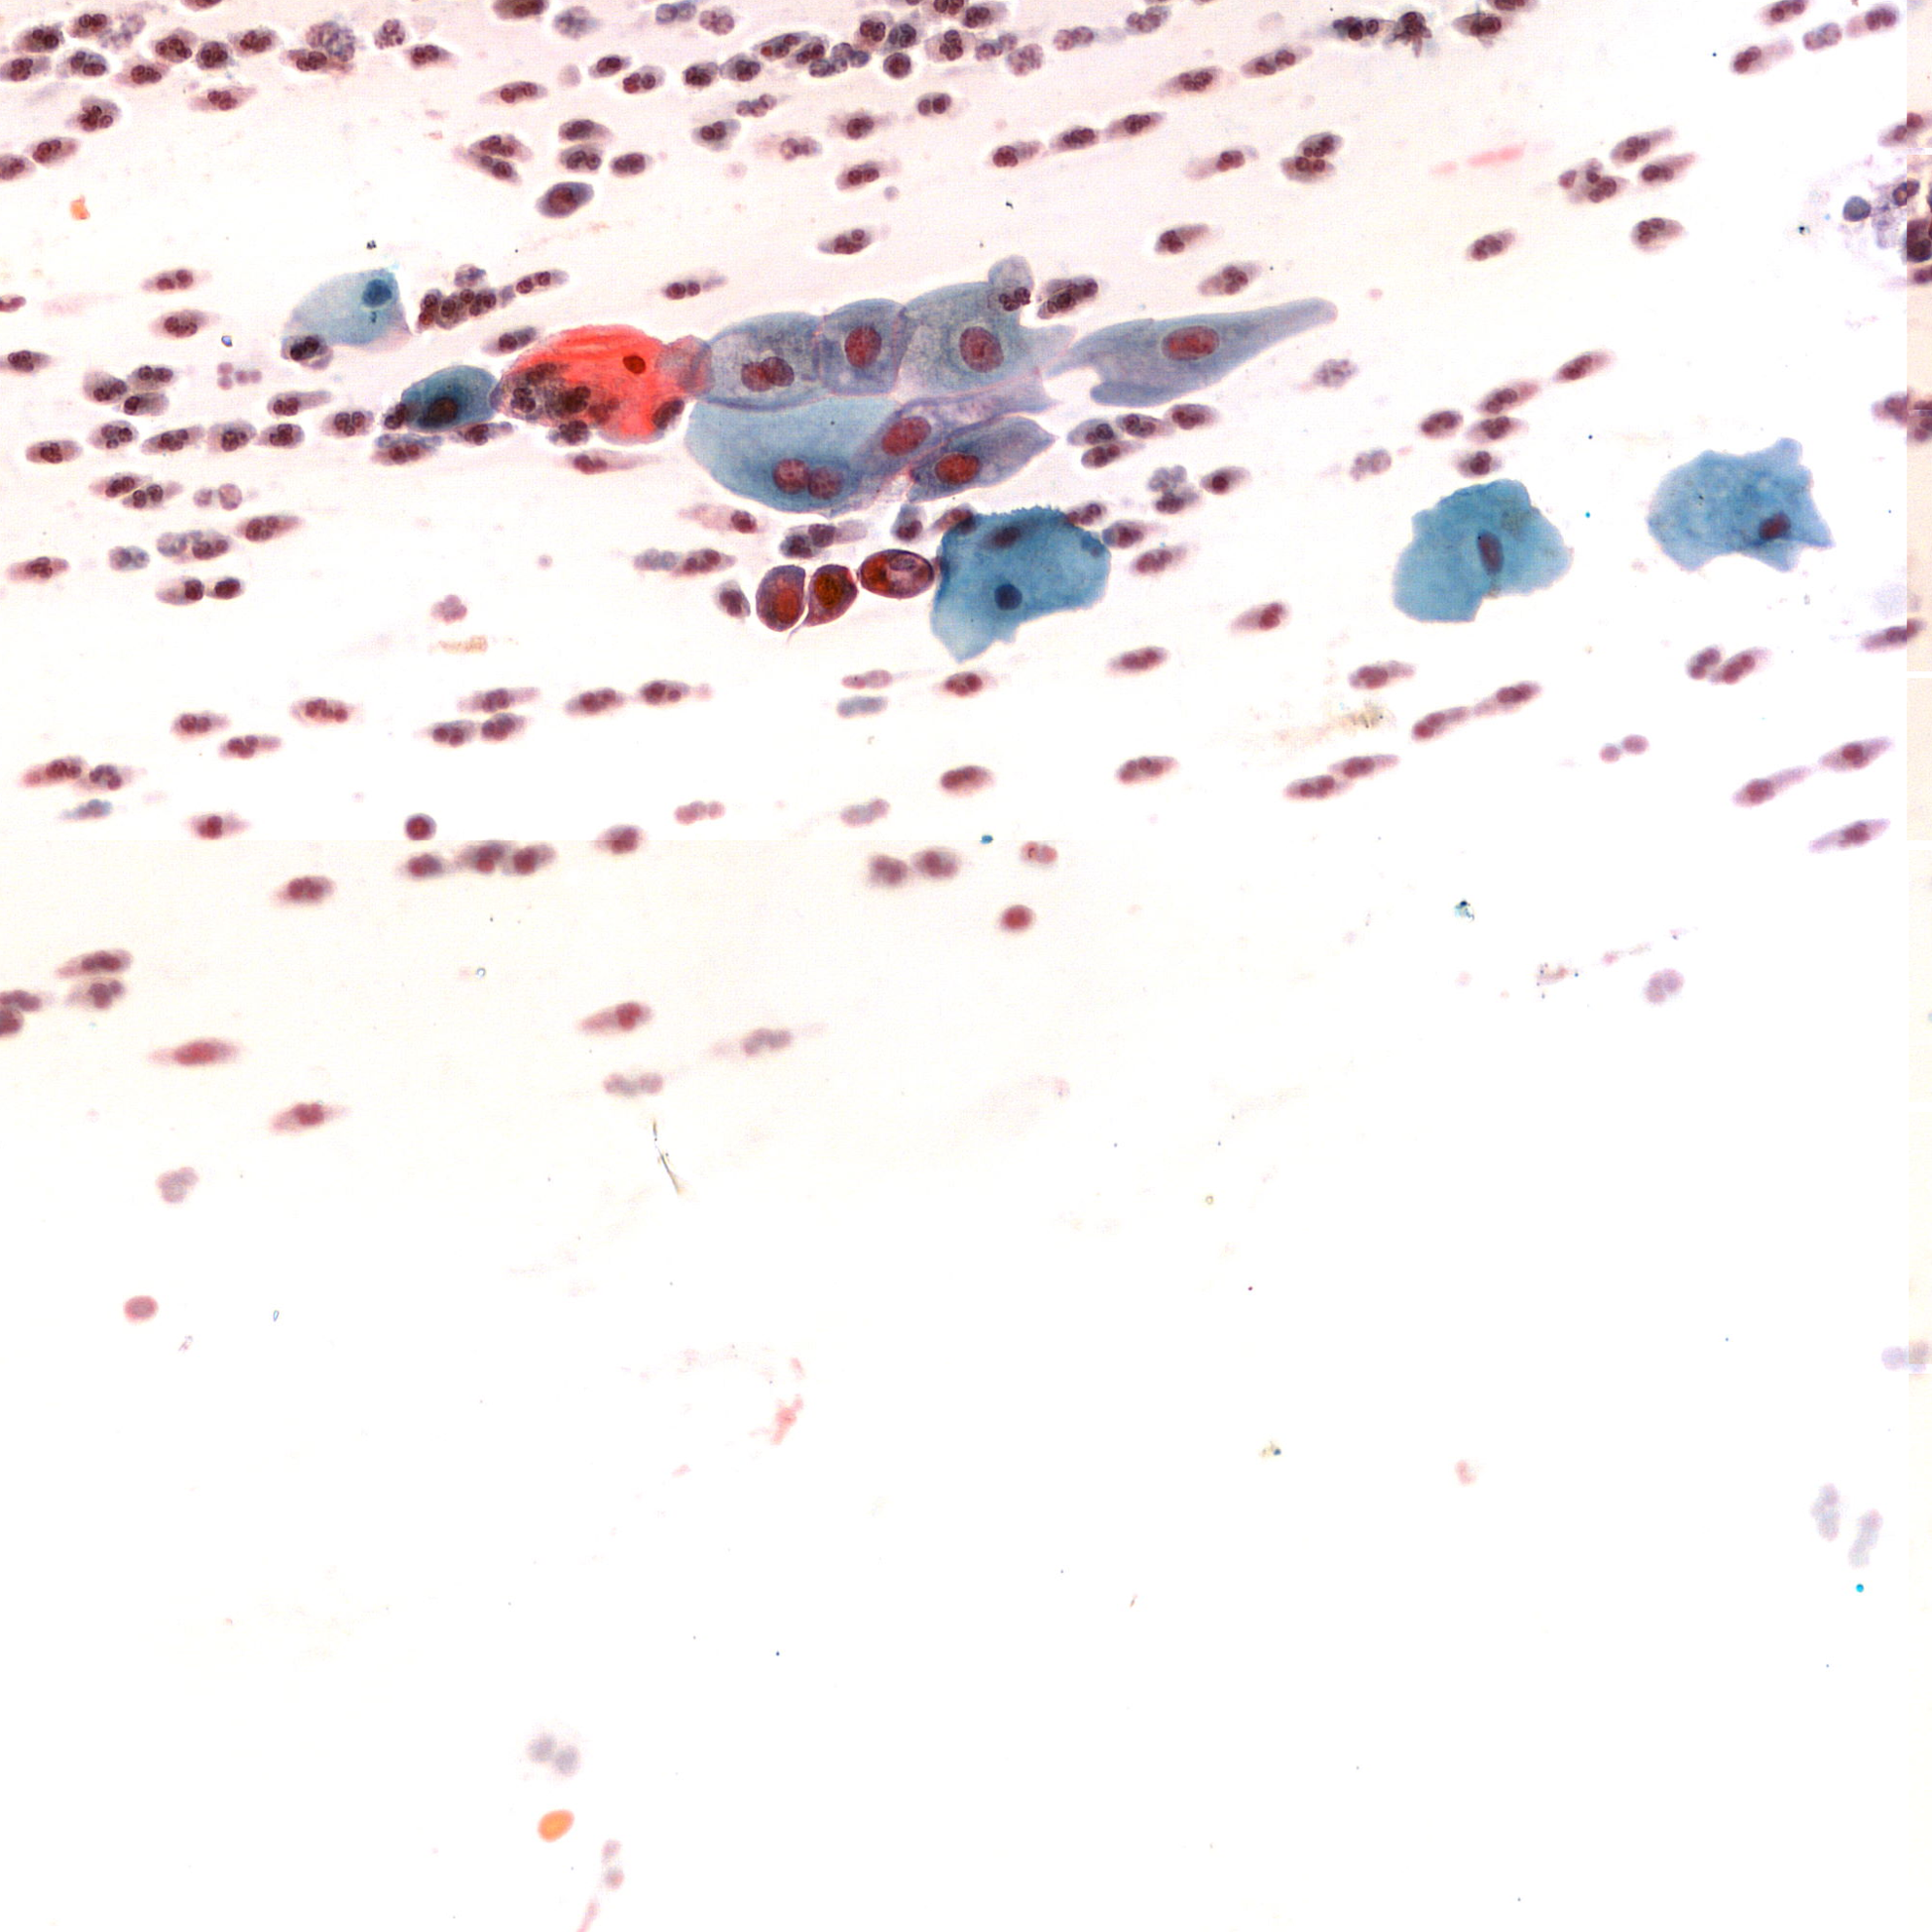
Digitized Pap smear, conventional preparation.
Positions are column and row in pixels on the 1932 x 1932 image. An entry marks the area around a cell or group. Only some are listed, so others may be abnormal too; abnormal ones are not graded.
Epithelial cell abnormality at column 580, row 388
Epithelial cell abnormality at column 1004, row 390
Epithelial cell abnormality at column 721, row 427
Normal cells (NILM) at column 1728, row 505
Normal cells (NILM) at column 1473, row 553
Epithelial cell abnormality at column 1025, row 579